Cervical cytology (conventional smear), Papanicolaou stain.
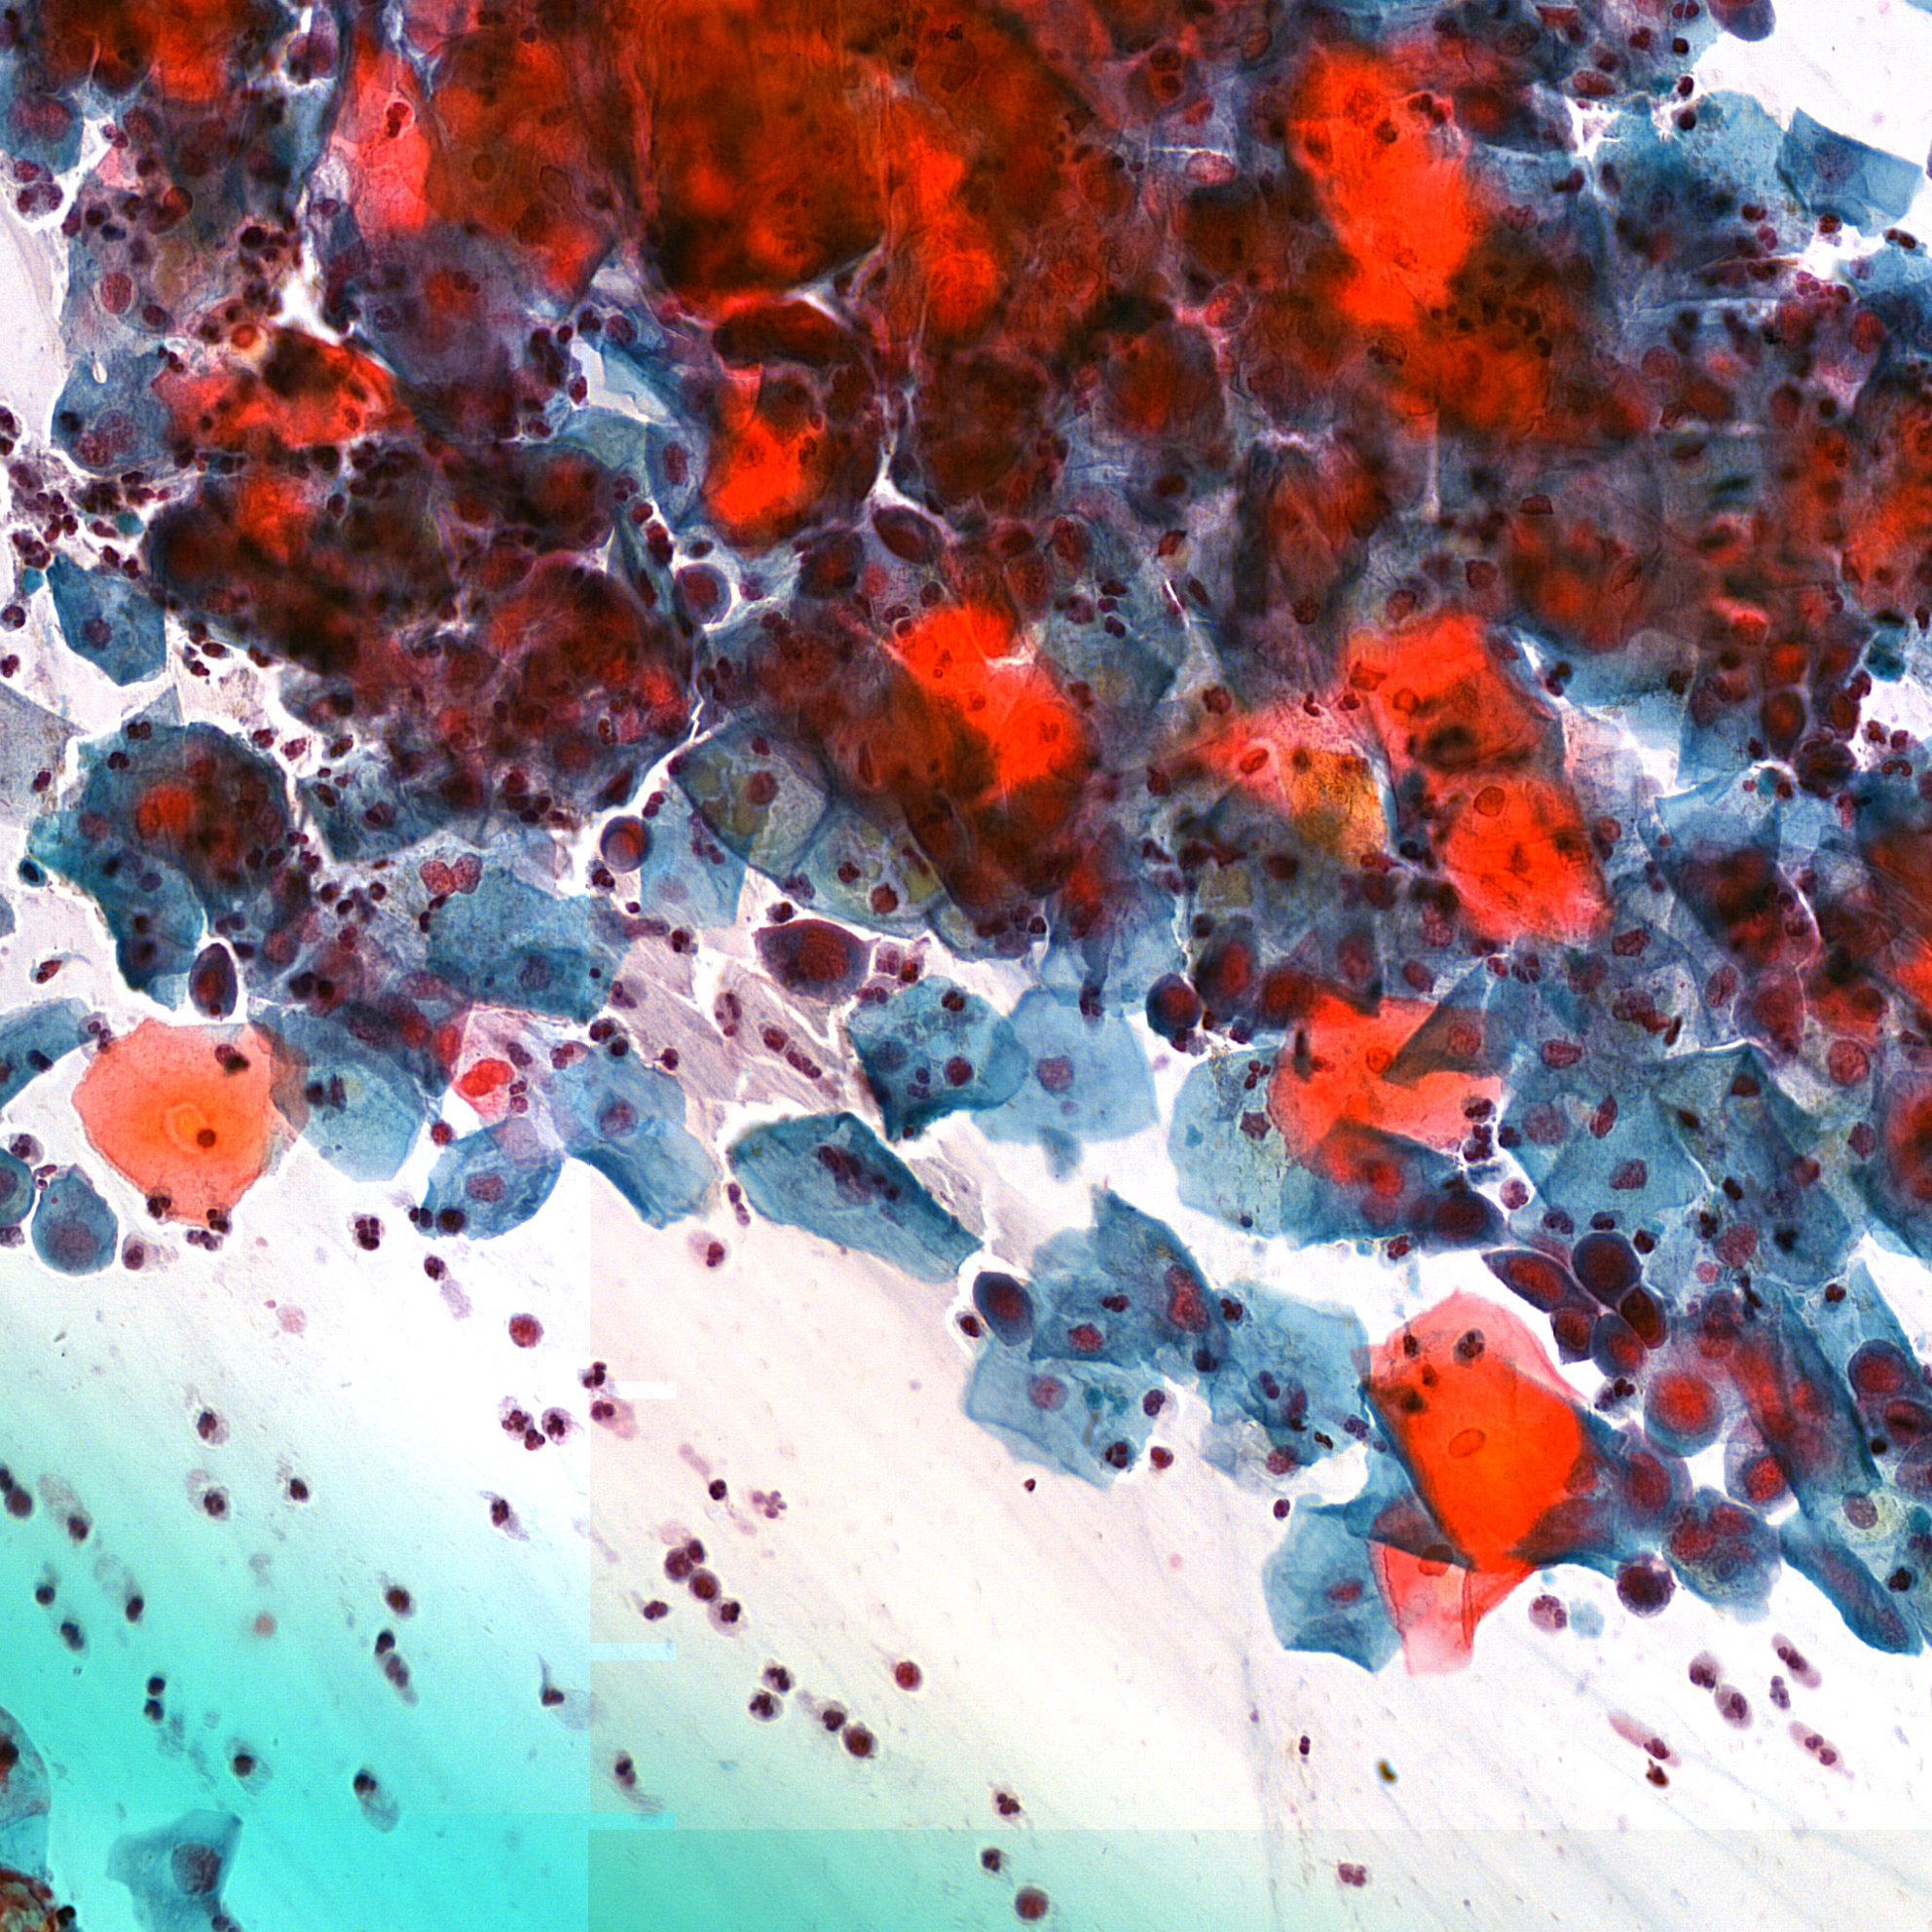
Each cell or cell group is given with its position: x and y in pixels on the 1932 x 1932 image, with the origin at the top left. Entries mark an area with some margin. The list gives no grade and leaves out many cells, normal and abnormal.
Normal cells (NILM) at x=996, y=1063
Normal cells (NILM) at x=490, y=1178
Normal cells (NILM) at x=849, y=1197
Normal cells (NILM) at x=1330, y=1587